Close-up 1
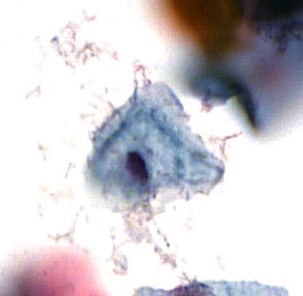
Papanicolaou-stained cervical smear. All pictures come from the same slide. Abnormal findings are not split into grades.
Not interpretable.
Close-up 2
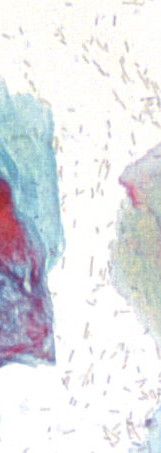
Classified as not interpretable.
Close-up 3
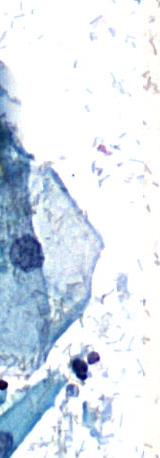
Interpretation: not interpretable.
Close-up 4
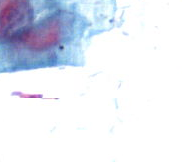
Seen here: not interpretable.
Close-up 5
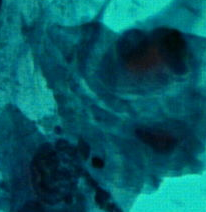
Interpretation: not interpretable.